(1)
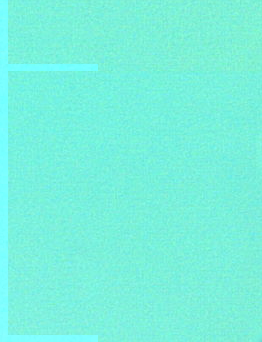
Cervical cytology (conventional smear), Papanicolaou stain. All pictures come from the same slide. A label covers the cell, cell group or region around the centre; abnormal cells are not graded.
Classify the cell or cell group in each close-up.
Read as unsuitable for assessment.
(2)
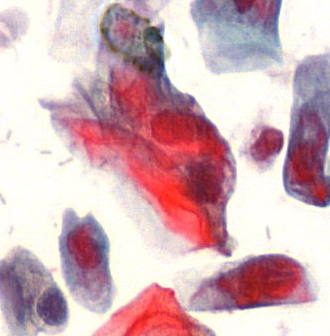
Epithelial cell abnormality.
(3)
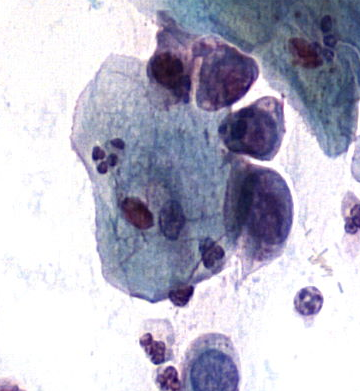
Interpretation: epithelial cell abnormality.
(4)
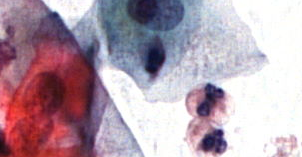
Read as unsuitable for assessment.
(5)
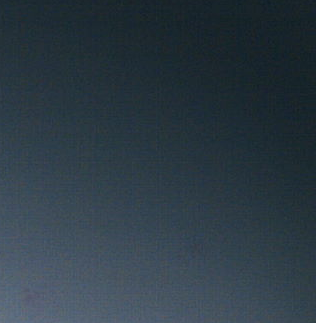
Classified as unsuitable for assessment.
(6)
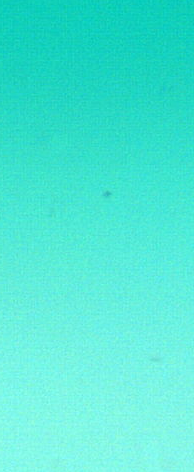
Interpretation: unsuitable for assessment.
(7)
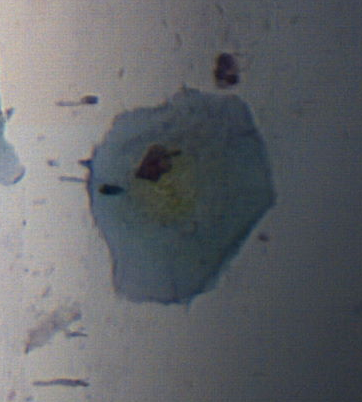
Read as normal, NILM.
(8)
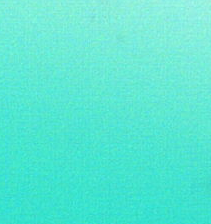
Unsuitable for assessment.